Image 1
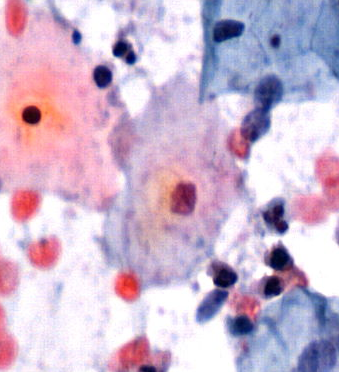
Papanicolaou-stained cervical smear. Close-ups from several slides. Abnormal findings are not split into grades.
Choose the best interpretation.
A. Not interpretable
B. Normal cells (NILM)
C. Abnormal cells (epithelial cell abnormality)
B. Normal cells (NILM)
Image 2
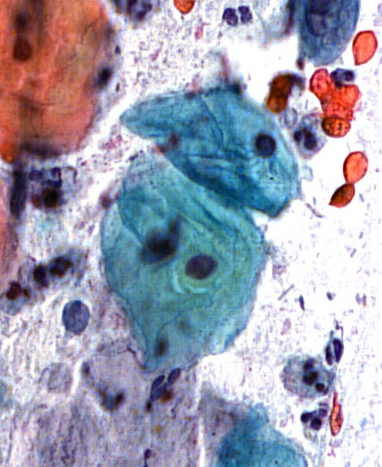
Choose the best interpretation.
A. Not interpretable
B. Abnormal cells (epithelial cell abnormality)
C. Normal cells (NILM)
C. Normal cells (NILM)